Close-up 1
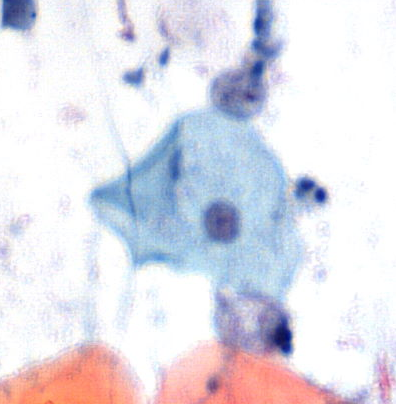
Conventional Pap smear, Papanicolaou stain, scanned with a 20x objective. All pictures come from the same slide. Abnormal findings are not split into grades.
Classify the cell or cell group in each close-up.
Seen here: not suitable for evaluation.
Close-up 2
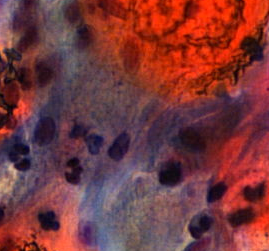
Interpretation: not suitable for evaluation.
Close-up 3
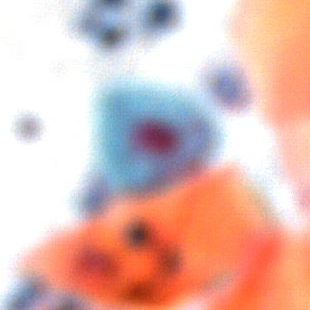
Seen here: not suitable for evaluation.
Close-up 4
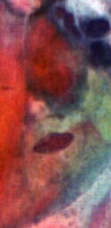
Not suitable for evaluation.
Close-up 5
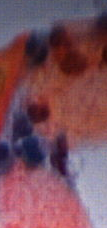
Classified as not suitable for evaluation.